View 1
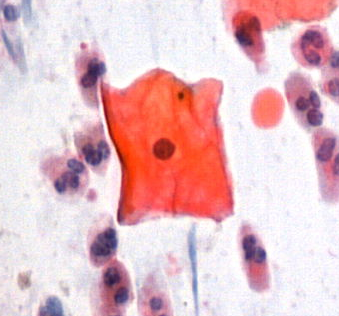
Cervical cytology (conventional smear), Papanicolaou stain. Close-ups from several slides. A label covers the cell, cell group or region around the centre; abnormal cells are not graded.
Screening result: normal, NILM
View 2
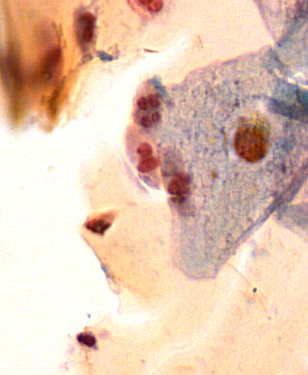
Screening result: normal, NILM
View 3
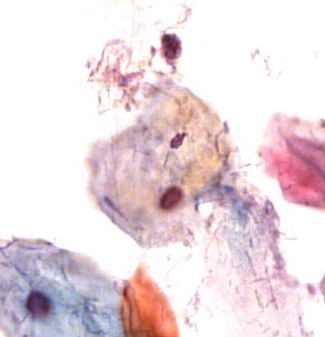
Screening result: normal, NILM
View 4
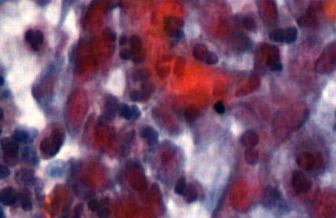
Screening result: abnormal cells (epithelial cell abnormality)
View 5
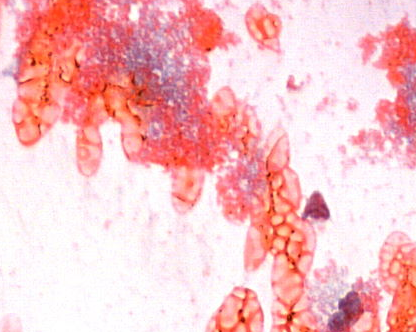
Screening result: not suitable for evaluation
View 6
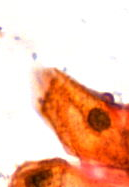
Screening result: normal, NILM